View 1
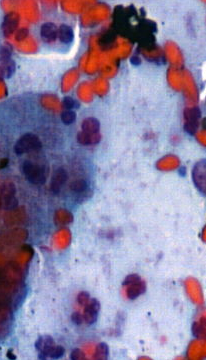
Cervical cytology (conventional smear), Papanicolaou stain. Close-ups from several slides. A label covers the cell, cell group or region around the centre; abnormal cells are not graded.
{"screening_result": "not interpretable"}
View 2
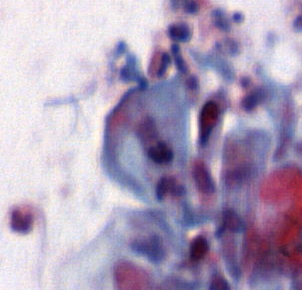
{"screening_result": "not interpretable"}
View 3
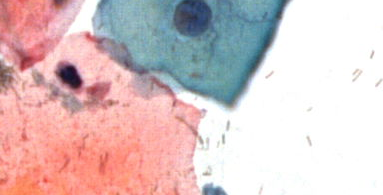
{"screening_result": "normal cells (NILM)"}
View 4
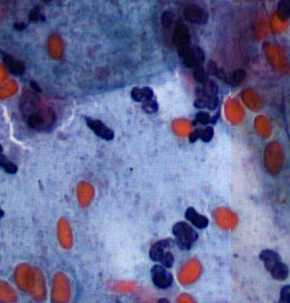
{"screening_result": "not interpretable"}
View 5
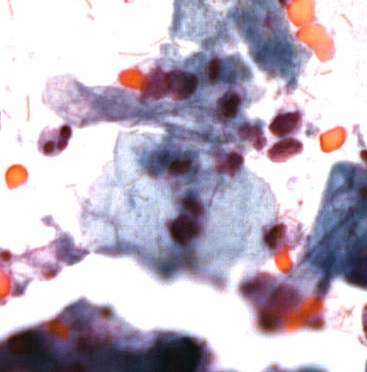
{"screening_result": "not interpretable"}
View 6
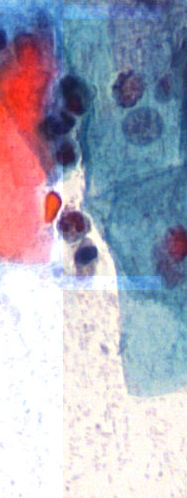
{"screening_result": "normal cells (NILM)"}
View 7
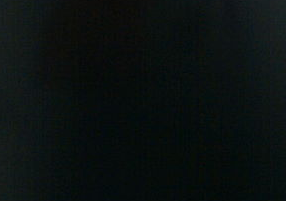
{"screening_result": "not interpretable"}
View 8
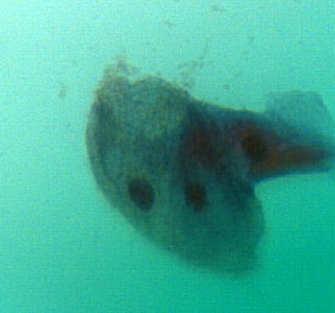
{"screening_result": "normal cells (NILM)"}